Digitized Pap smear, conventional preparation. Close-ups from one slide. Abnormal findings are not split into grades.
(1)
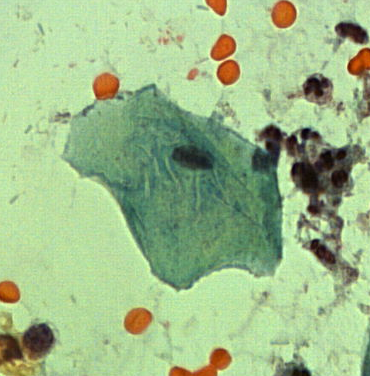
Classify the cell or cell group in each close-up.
Normal cells (NILM).
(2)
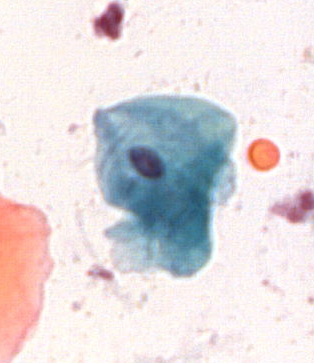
Classified as normal cells (NILM).
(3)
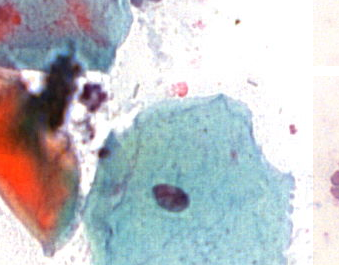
Seen here: normal cells (NILM).
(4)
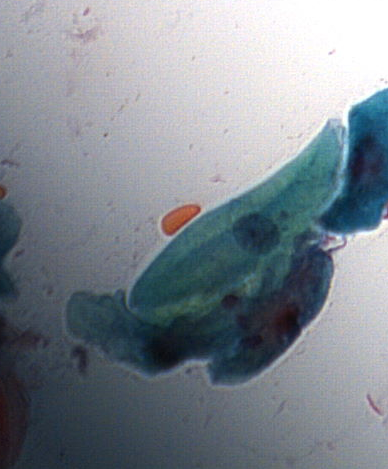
Interpretation: normal cells (NILM).